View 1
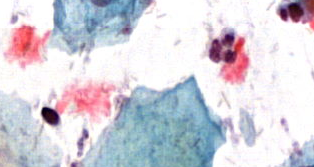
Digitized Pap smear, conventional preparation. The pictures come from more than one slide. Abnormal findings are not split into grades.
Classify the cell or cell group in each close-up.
Classified as not suitable for evaluation.
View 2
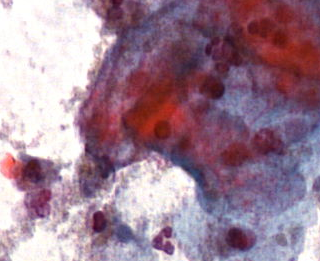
Seen here: not suitable for evaluation.
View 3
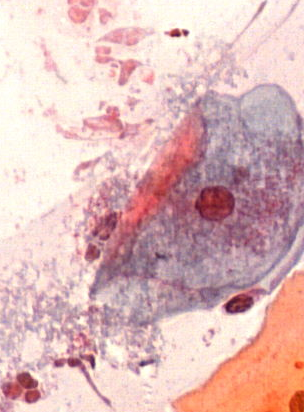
Seen here: no epithelial abnormality (NILM).
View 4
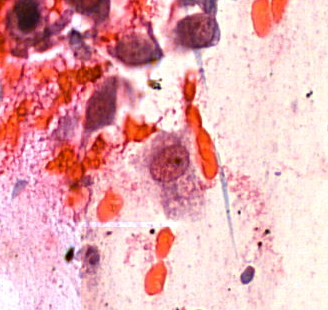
Seen here: not suitable for evaluation.
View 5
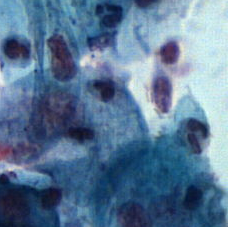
No epithelial abnormality (NILM).
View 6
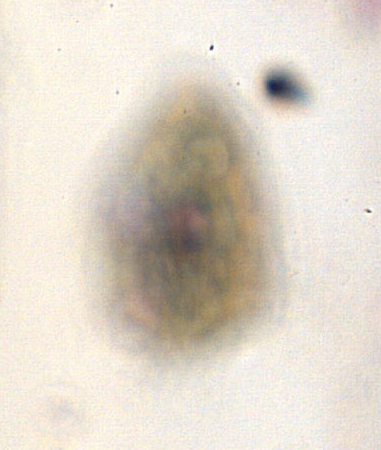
Not suitable for evaluation.